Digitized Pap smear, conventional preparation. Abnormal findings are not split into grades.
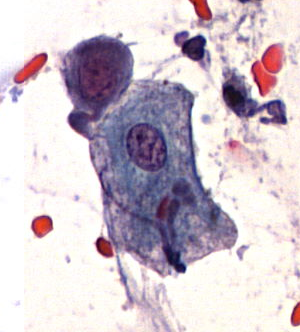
Screening result: abnormal cells (epithelial cell abnormality)